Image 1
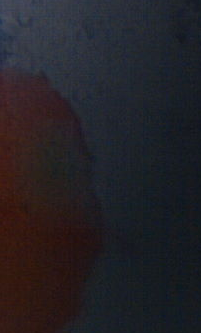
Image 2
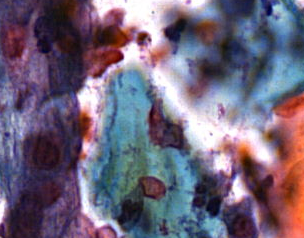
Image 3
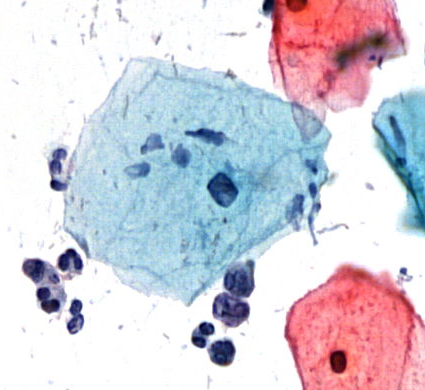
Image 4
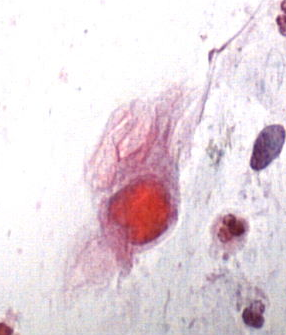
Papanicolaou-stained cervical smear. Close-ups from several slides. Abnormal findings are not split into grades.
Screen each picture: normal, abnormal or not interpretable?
Image 1: not interpretable
Image 2: not interpretable
Image 3: no epithelial abnormality (NILM)
Image 4: abnormal cells (epithelial cell abnormality)